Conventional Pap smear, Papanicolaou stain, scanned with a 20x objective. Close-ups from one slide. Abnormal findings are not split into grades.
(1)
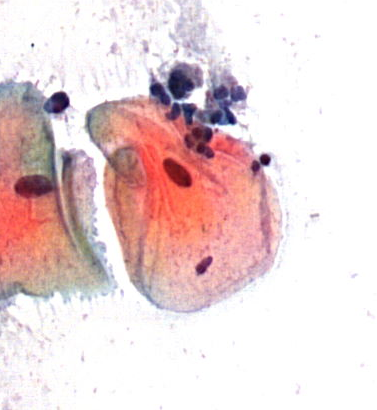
Normal cells (NILM).
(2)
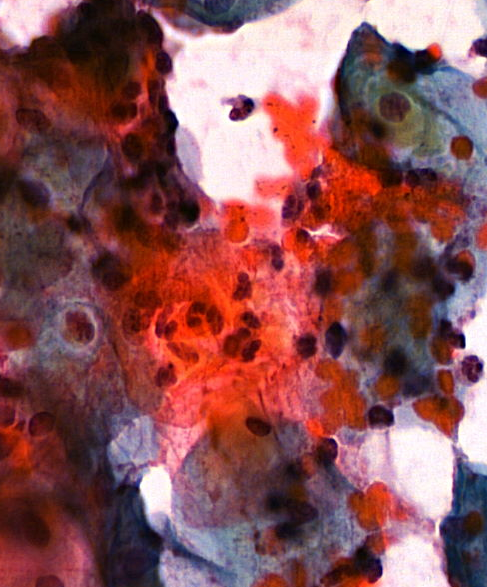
Read as normal cells (NILM).
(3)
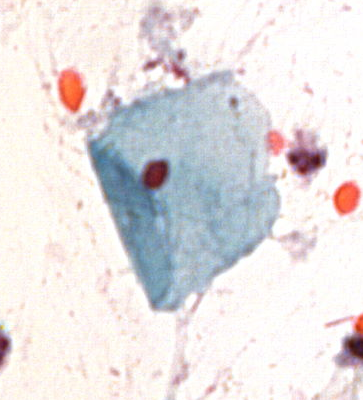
Read as normal cells (NILM).